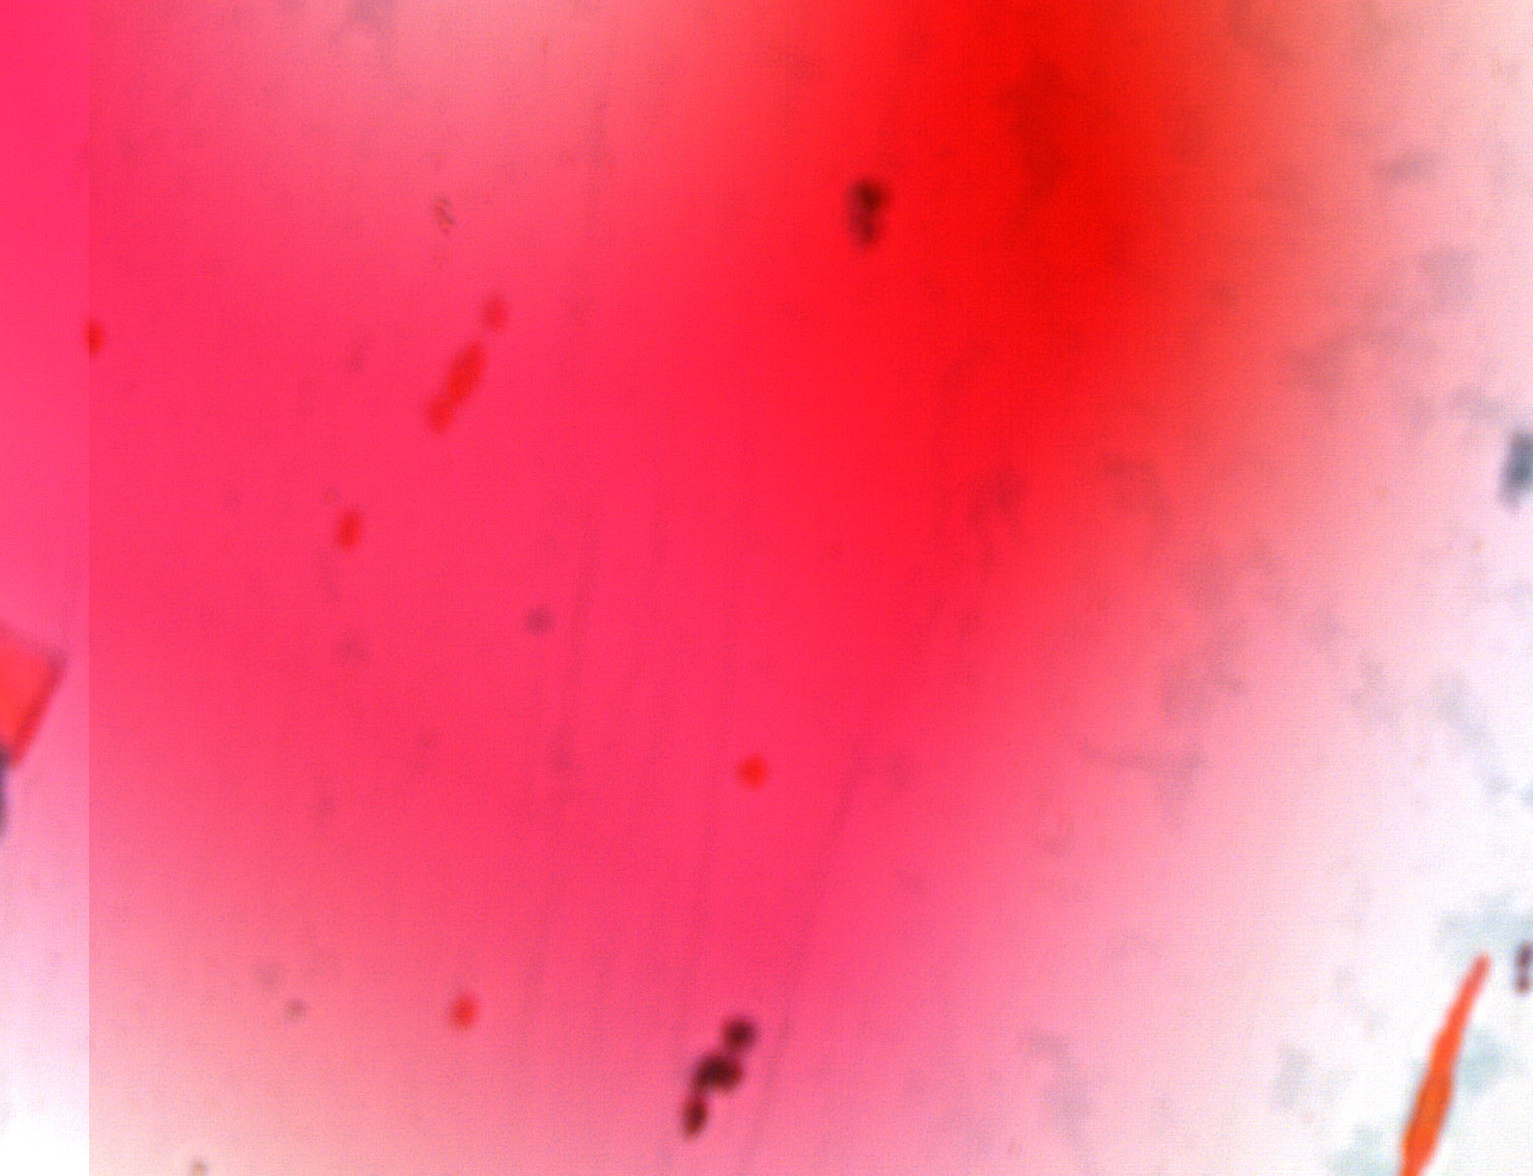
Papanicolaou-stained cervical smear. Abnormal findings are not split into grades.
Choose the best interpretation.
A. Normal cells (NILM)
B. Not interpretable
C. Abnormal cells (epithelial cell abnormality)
B. Not interpretable